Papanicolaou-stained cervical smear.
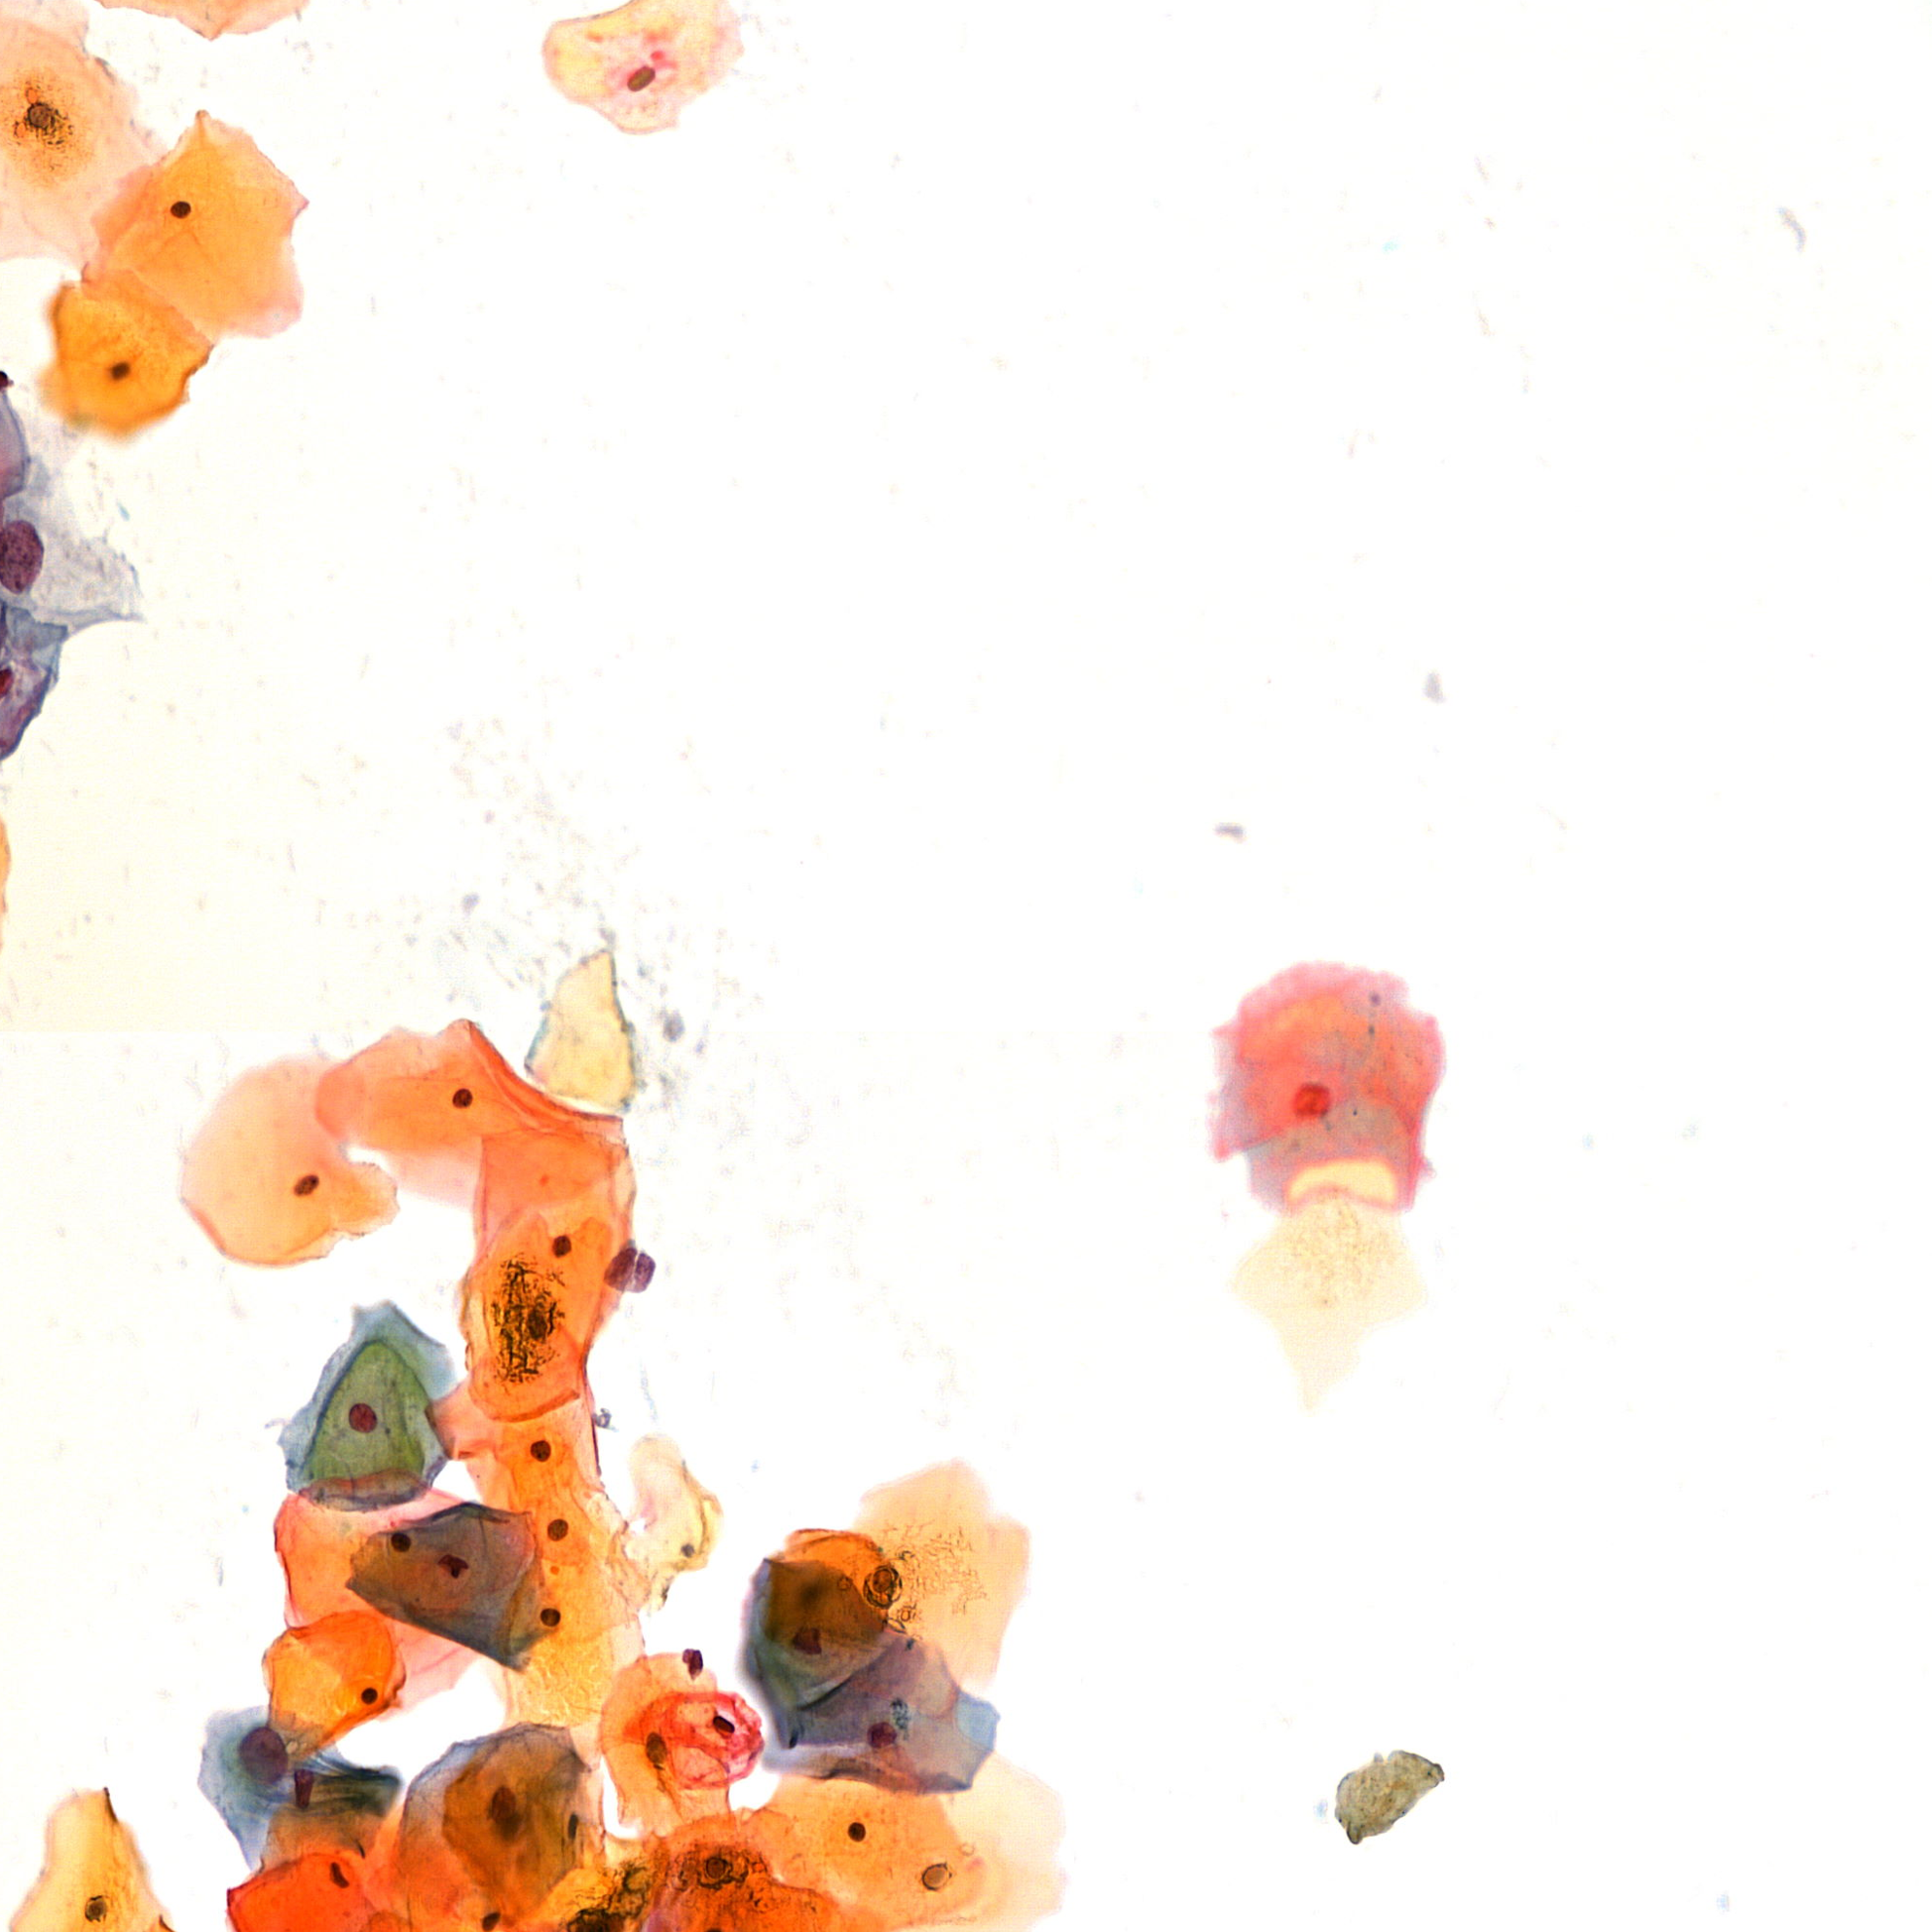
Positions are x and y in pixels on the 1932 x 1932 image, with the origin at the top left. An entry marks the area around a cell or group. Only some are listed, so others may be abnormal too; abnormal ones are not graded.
Normal, NILM at x=374, y=1410
Normal, NILM at x=448, y=1582
Normal, NILM at x=870, y=1680